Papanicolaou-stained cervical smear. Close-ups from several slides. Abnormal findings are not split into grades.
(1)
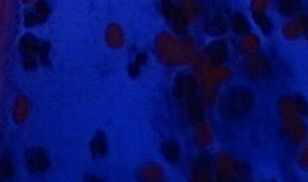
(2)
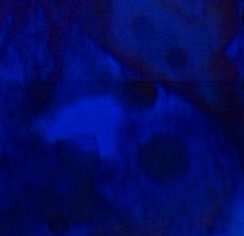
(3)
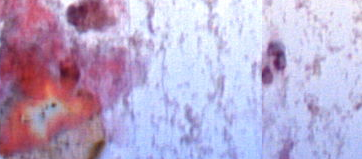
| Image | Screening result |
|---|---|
| 1 | not suitable for evaluation |
| 2 | not suitable for evaluation |
| 3 | not suitable for evaluation |